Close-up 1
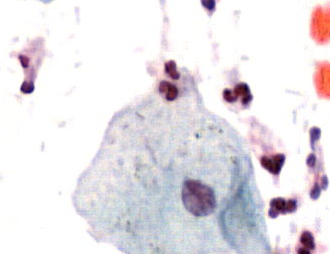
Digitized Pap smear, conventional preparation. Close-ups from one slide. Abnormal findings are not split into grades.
Screening result: normal, NILM
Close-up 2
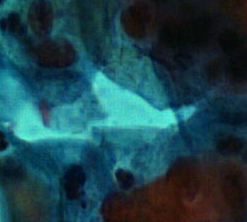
Screening result: unsuitable for assessment